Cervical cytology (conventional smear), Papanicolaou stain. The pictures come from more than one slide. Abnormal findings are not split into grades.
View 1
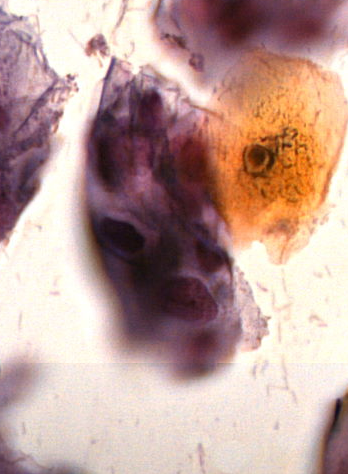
Screening result: abnormal epithelial cells
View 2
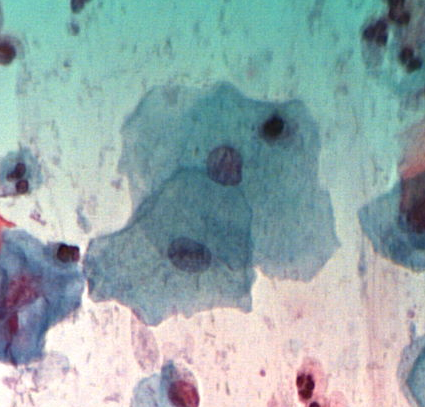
Screening result: normal cells (NILM)
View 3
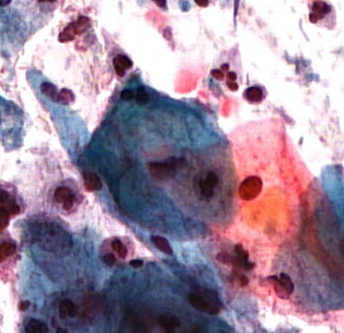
Screening result: normal cells (NILM)
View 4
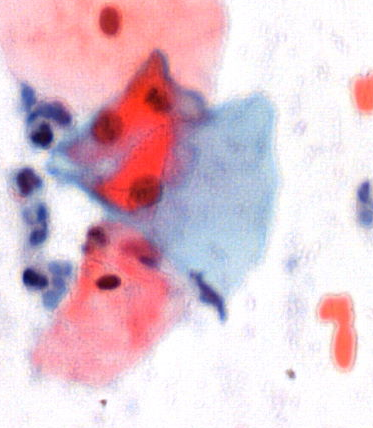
Screening result: unsuitable for assessment
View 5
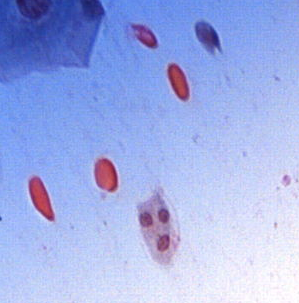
Screening result: unsuitable for assessment